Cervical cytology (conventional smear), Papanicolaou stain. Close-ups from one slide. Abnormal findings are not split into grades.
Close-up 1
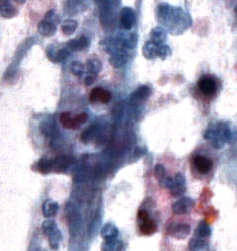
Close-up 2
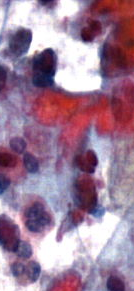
Close-up 1: unsuitable for assessment
Close-up 2: unsuitable for assessment